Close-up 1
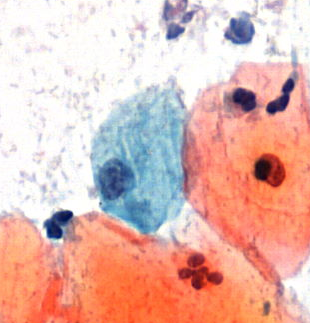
Cervical cytology (conventional smear), Papanicolaou stain.
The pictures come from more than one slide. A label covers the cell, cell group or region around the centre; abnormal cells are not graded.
Screening result: normal, NILM
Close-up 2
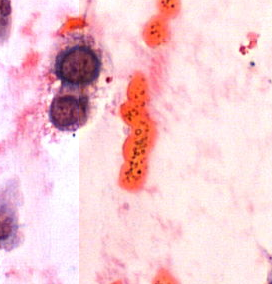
Screening result: normal, NILM
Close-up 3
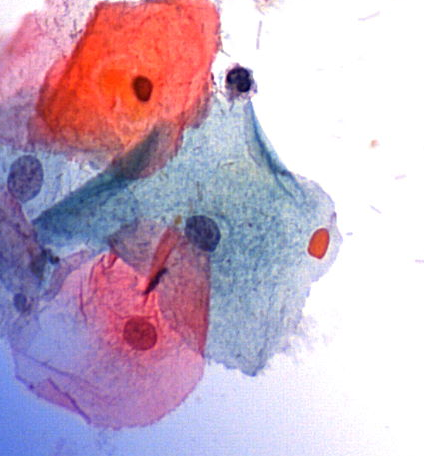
Screening result: normal, NILM
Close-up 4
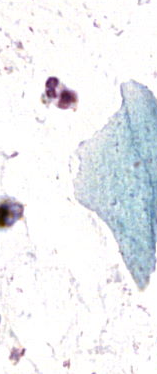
Screening result: unsuitable for assessment
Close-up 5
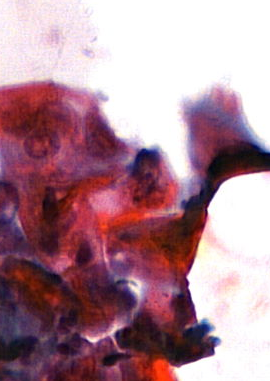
Screening result: unsuitable for assessment
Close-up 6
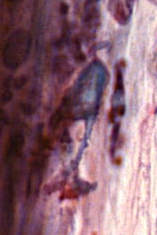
Screening result: unsuitable for assessment
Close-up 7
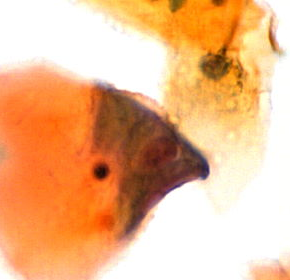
Screening result: normal, NILM
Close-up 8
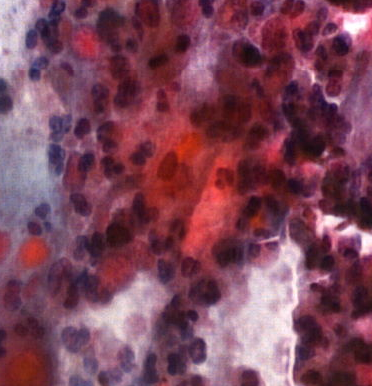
Screening result: unsuitable for assessment